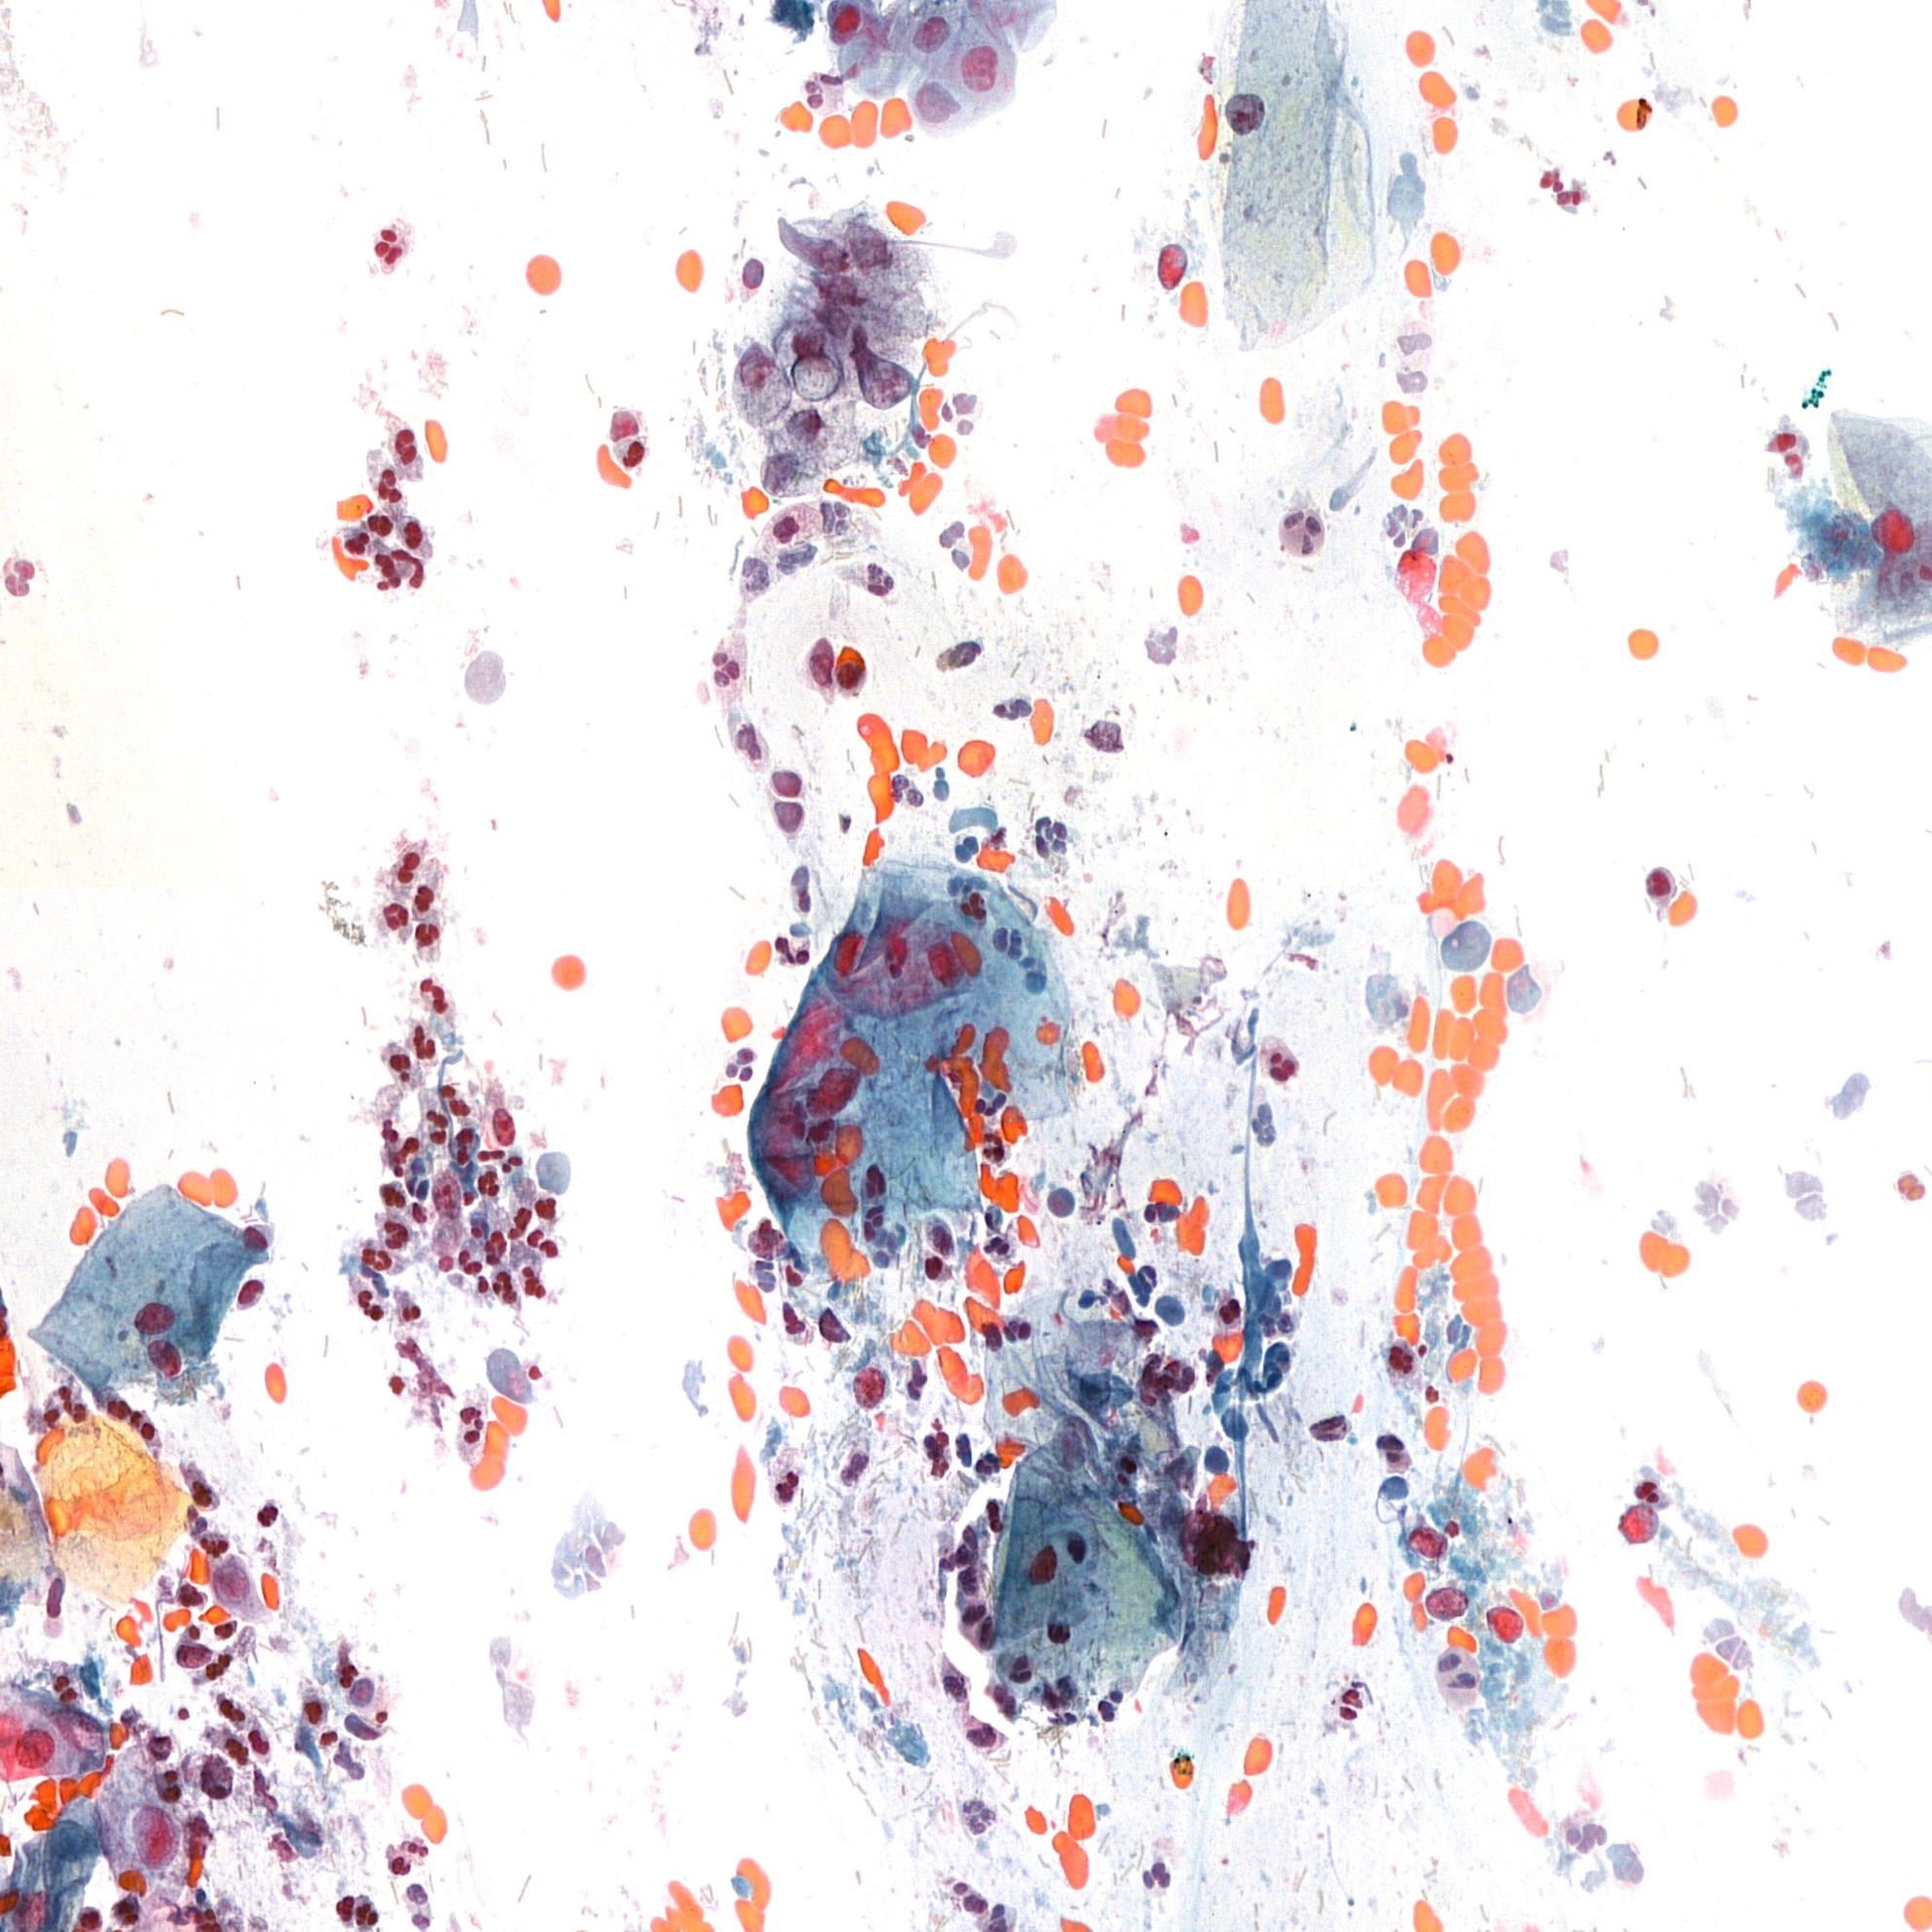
Digitized Pap smear, conventional preparation.
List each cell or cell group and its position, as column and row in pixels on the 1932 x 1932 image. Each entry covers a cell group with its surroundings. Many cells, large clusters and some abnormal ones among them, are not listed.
1. Normal cells (NILM): column 938, row 54
2. Normal cells (NILM): column 1290, row 165
3. Normal cells (NILM): column 856, row 313
4. Normal cells (NILM): column 176, row 1289
5. Normal cells (NILM): column 1082, row 1575